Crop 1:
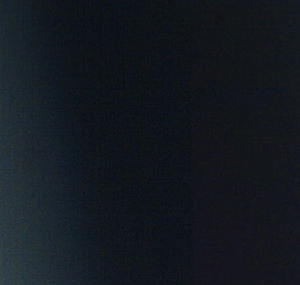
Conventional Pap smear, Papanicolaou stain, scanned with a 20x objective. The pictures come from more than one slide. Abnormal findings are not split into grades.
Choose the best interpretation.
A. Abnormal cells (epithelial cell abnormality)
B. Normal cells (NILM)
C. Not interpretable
C. Not interpretable
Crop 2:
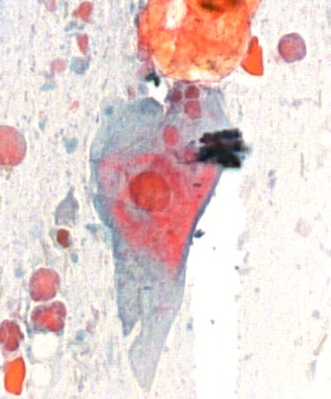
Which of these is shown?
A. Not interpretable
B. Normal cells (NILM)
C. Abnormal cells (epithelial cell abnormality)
B. Normal cells (NILM)